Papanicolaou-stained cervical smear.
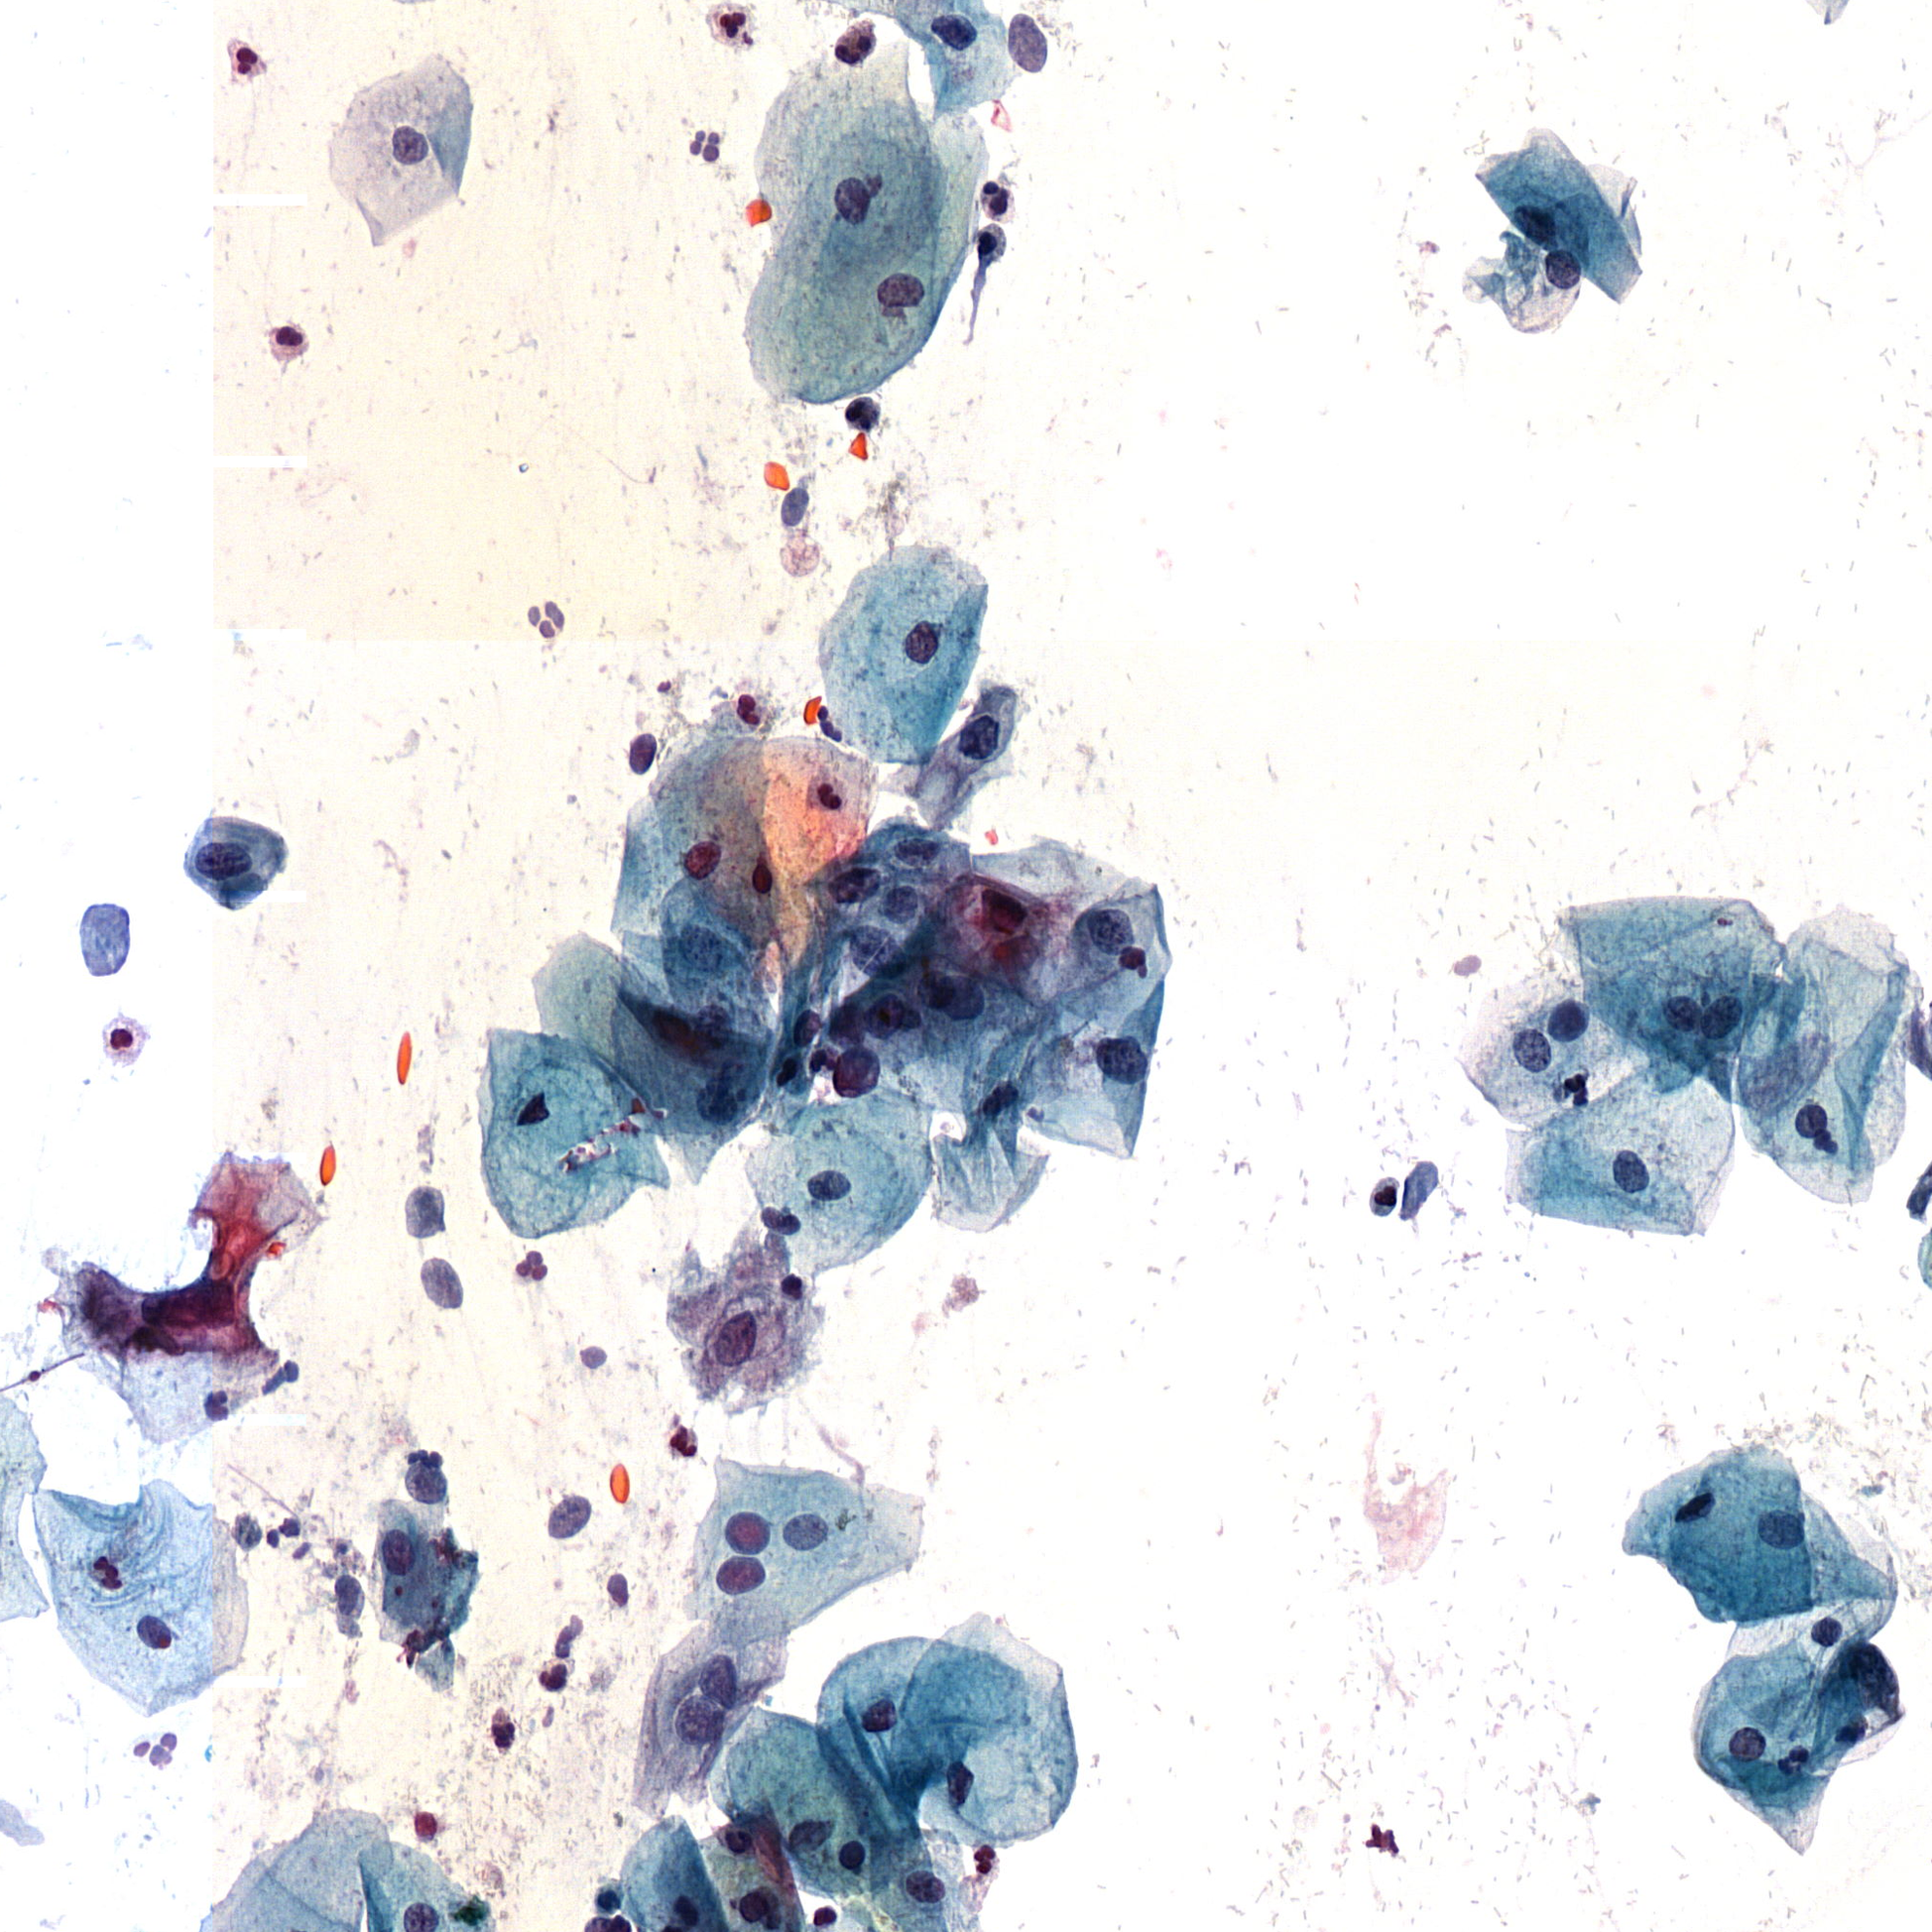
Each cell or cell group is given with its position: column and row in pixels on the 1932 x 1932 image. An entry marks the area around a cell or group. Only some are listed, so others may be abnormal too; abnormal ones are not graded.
- column 942, row 19: abnormal cells (epithelial cell abnormality)
- column 856, row 268: normal cells (NILM)
- column 124, row 1361: abnormal cells (epithelial cell abnormality)
- column 814, row 1544: normal cells (NILM)
- column 425, row 1577: normal cells (NILM)
- column 153, row 1598: normal cells (NILM)
- column 675, row 1876: abnormal cells (epithelial cell abnormality)